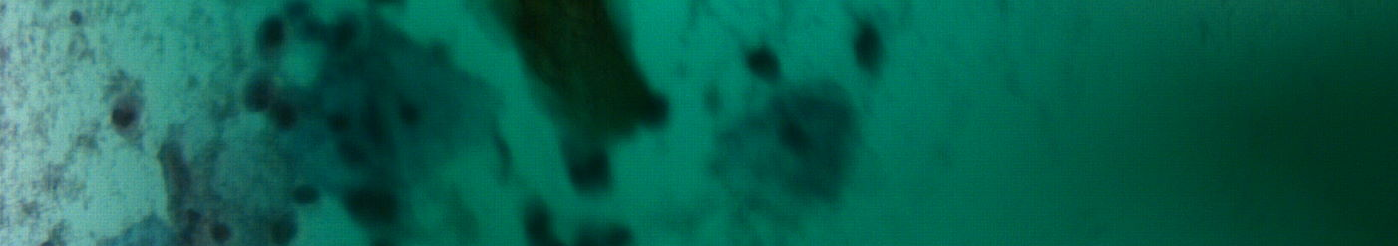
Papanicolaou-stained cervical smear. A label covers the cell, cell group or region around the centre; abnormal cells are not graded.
Classified as unsuitable for assessment.